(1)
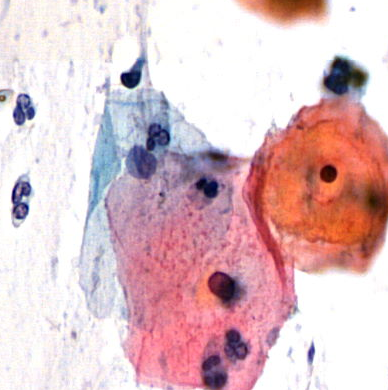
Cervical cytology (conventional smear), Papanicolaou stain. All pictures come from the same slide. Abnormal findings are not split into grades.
Interpretation: no epithelial abnormality (NILM).
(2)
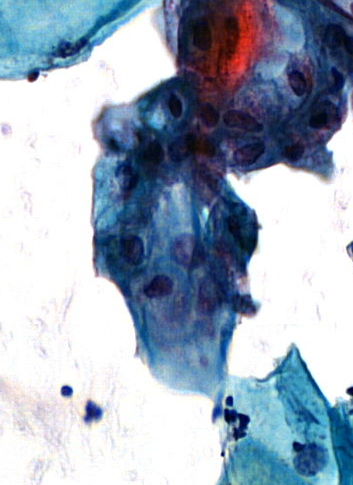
Abnormal epithelial cells.
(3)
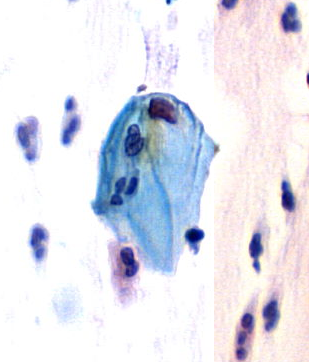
Seen here: no epithelial abnormality (NILM).
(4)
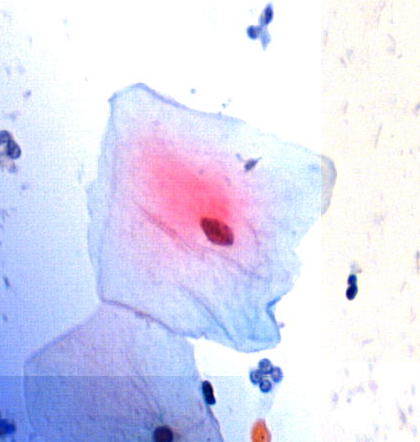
Interpretation: no epithelial abnormality (NILM).
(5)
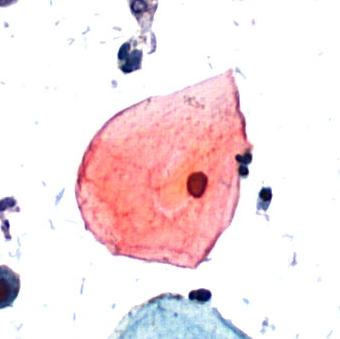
Read as no epithelial abnormality (NILM).
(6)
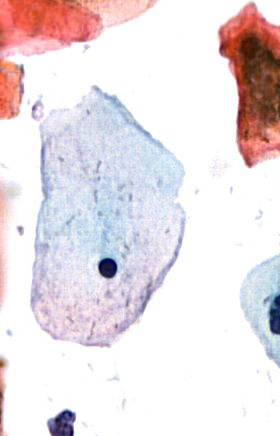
No epithelial abnormality (NILM).
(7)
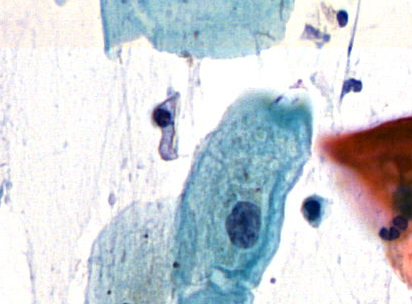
Read as abnormal epithelial cells.
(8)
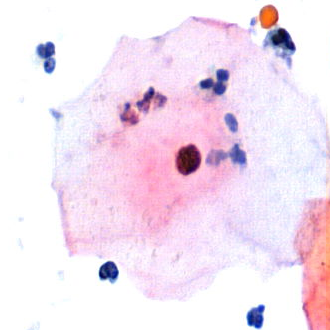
No epithelial abnormality (NILM).